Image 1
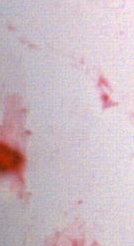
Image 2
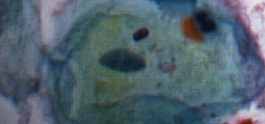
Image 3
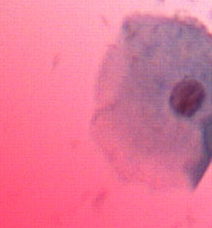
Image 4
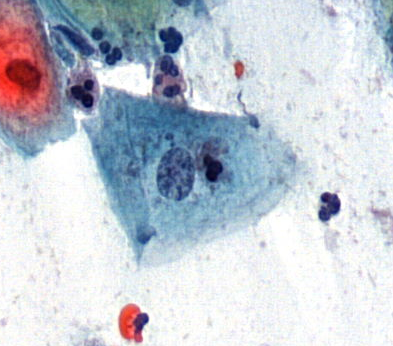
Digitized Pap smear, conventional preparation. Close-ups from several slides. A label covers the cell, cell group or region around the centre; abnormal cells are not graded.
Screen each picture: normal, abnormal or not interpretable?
Image 1: not interpretable
Image 2: negative for intraepithelial lesion or malignancy (NILM)
Image 3: not interpretable
Image 4: epithelial cell abnormality